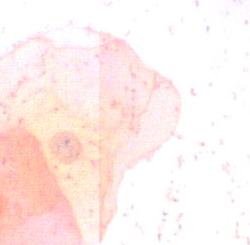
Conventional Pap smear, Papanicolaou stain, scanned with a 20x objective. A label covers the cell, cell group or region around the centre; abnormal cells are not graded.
{"screening_result": "not interpretable"}